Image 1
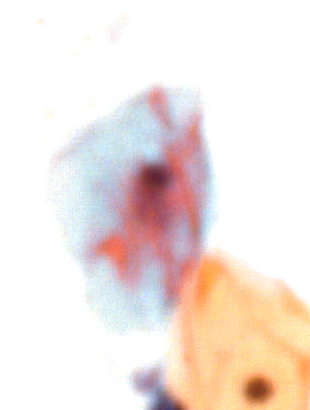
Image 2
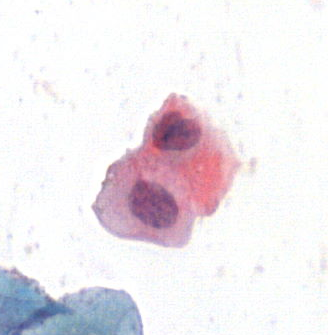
Conventional Pap smear, Papanicolaou stain, scanned with a 20x objective.
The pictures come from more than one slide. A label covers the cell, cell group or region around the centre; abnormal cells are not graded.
Image 1: unsuitable for assessment
Image 2: abnormal epithelial cells